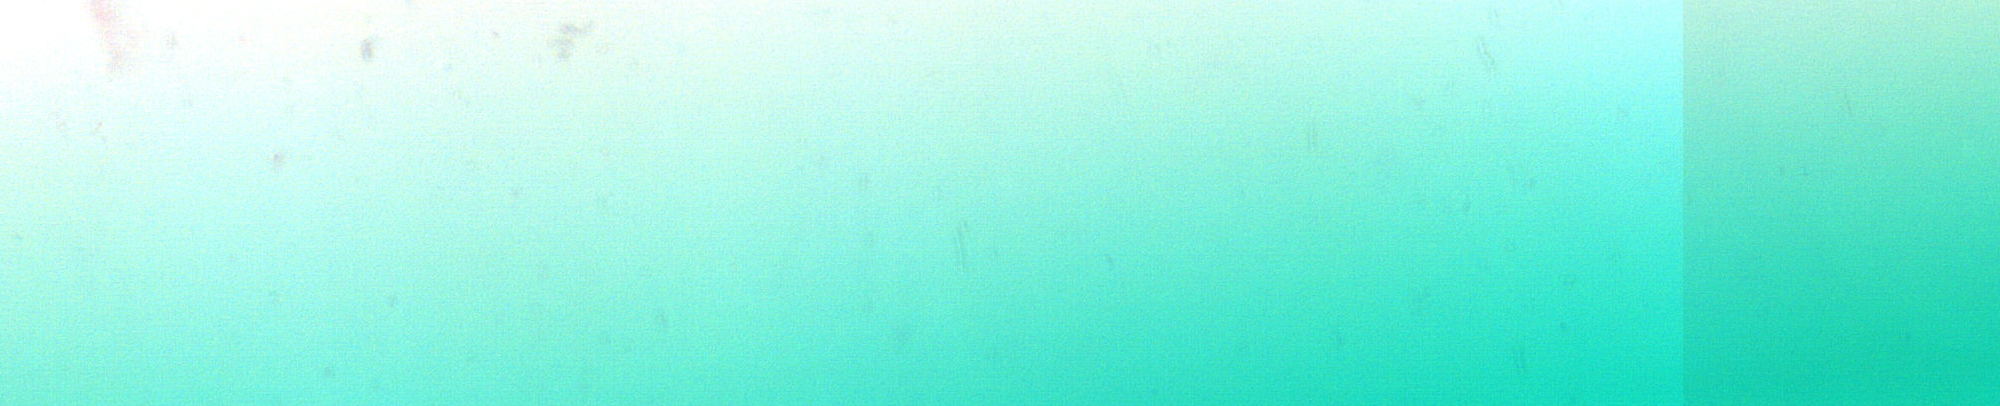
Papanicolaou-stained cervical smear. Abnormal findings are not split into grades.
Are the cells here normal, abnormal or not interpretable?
Seen here: unsuitable for assessment.